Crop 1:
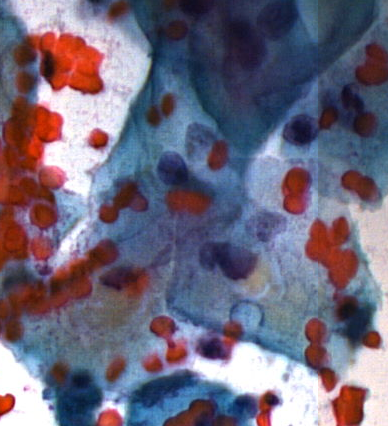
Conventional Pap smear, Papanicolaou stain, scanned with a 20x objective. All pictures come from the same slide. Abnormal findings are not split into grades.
Screening result: normal cells (NILM)
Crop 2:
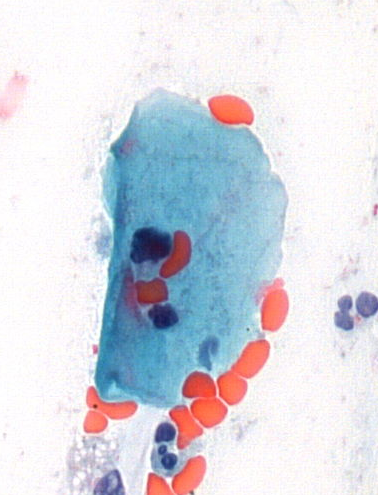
Screening result: normal cells (NILM)
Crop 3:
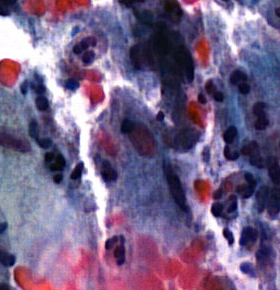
Screening result: normal cells (NILM)
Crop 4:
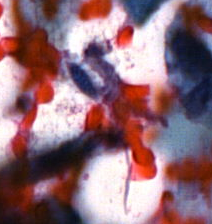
Screening result: epithelial cell abnormality
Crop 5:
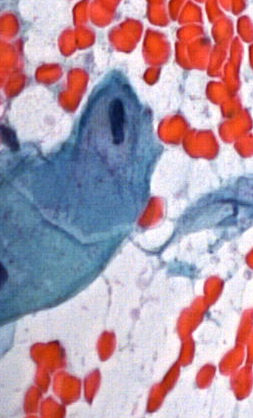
Screening result: epithelial cell abnormality